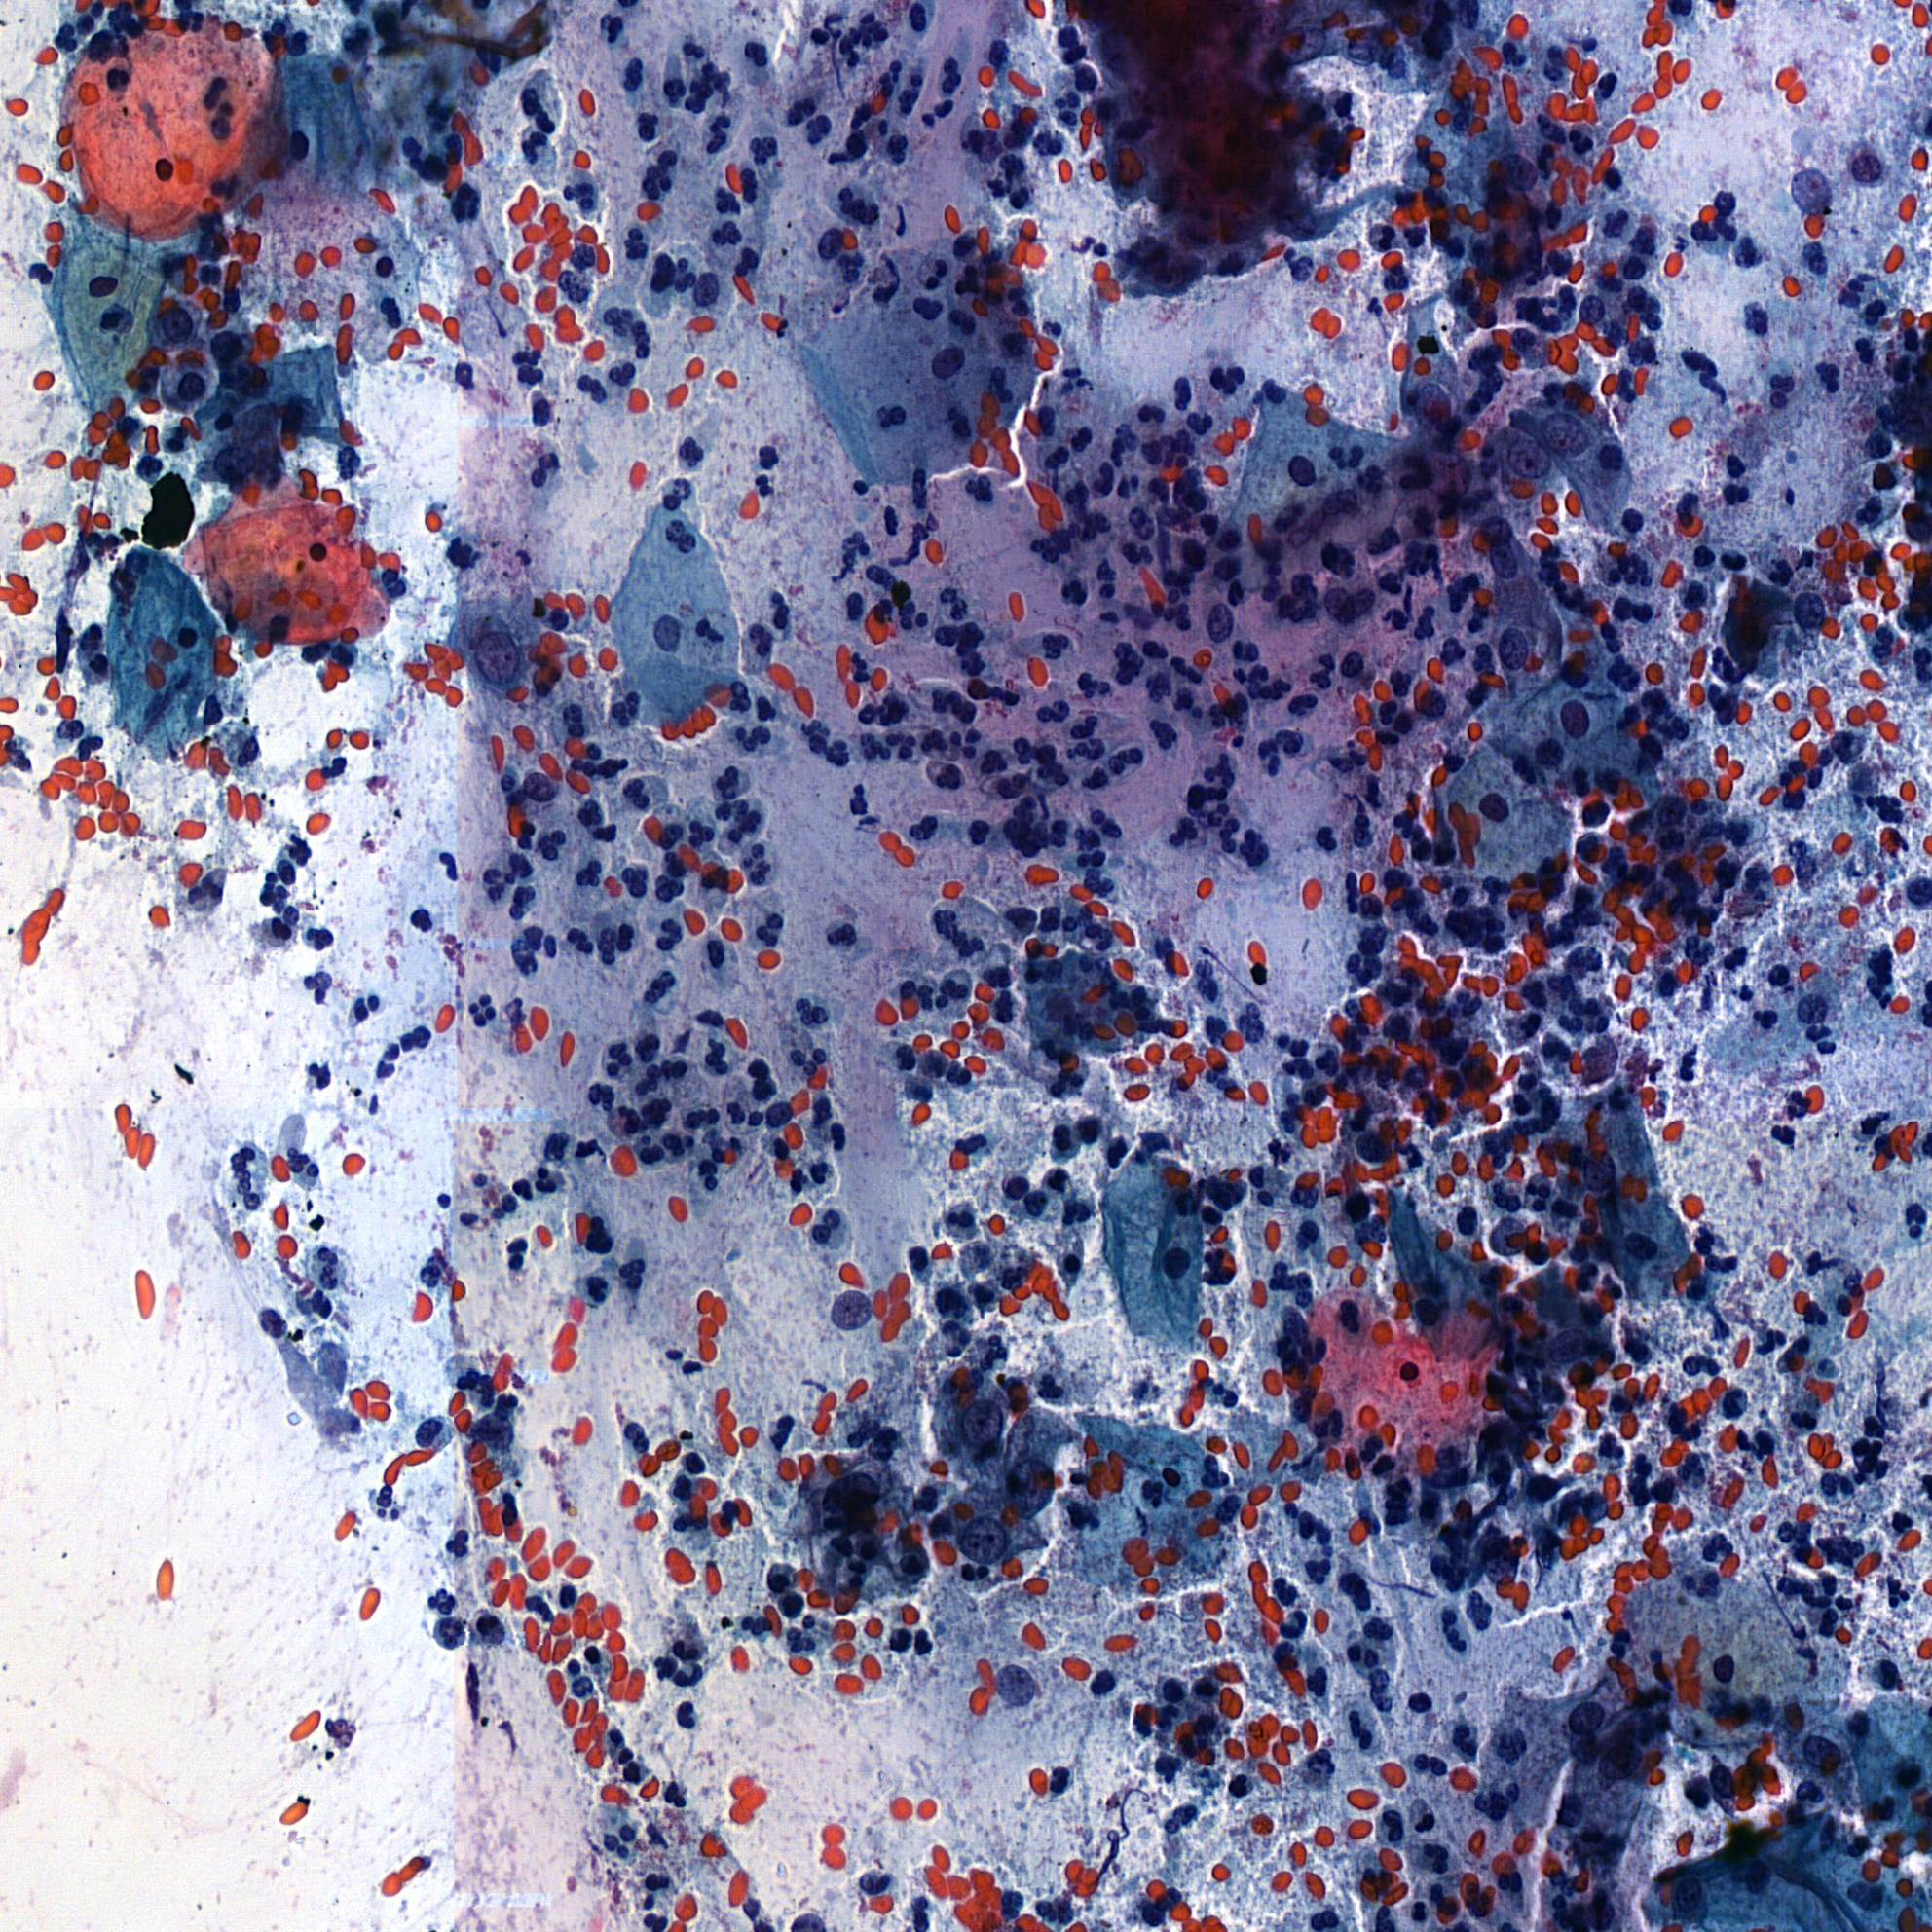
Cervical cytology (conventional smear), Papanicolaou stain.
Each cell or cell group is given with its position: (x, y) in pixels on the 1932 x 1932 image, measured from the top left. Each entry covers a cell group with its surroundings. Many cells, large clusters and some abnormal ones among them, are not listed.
- (749, 5): not interpretable
- (1919, 50): not interpretable
- (334, 139): normal cells (NILM)
- (171, 155): normal cells (NILM)
- (671, 193): not interpretable
- (89, 321): normal cells (NILM)
- (1762, 445): not interpretable
- (1280, 469): normal cells (NILM)
- (1920, 596): not interpretable
- (674, 621): normal cells (NILM)
- (1530, 813): normal cells (NILM)
- (848, 1181): not interpretable
- (1615, 1181): normal cells (NILM)
- (1824, 1207): not interpretable
- (1159, 1254): normal cells (NILM)